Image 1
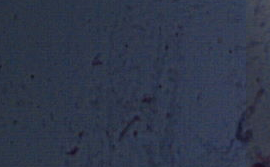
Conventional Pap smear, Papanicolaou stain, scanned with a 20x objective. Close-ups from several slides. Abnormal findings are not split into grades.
Screening result: unsuitable for assessment
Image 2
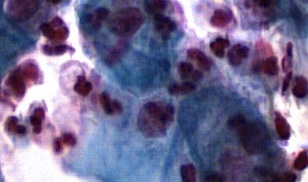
Screening result: normal cells (NILM)
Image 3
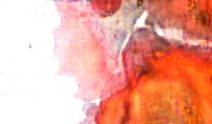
Screening result: unsuitable for assessment
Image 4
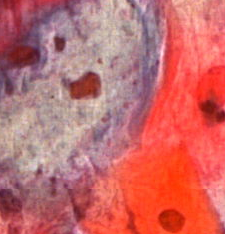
Screening result: normal cells (NILM)
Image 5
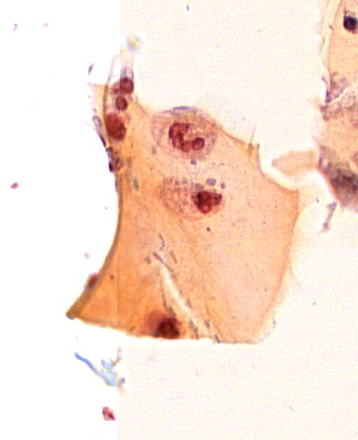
Screening result: abnormal cells (epithelial cell abnormality)
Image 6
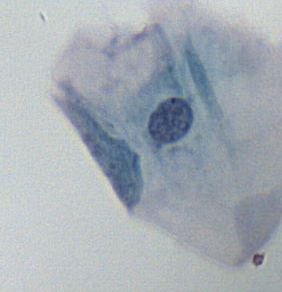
Screening result: normal cells (NILM)